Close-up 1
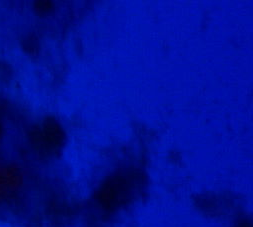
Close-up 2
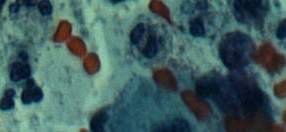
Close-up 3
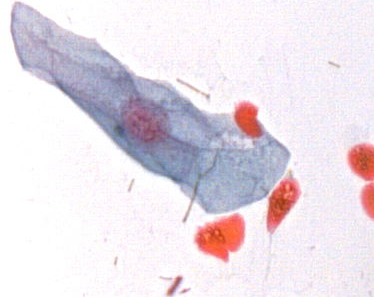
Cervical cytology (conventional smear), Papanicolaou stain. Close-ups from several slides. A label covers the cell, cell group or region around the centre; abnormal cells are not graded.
Close-up 1: not interpretable
Close-up 2: not interpretable
Close-up 3: no epithelial abnormality (NILM)